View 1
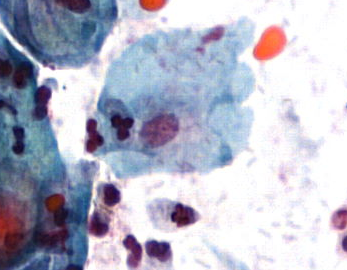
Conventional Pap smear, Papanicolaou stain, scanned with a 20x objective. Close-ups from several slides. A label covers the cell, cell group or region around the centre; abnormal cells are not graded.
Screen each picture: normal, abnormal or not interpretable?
Interpretation: no epithelial abnormality (NILM).
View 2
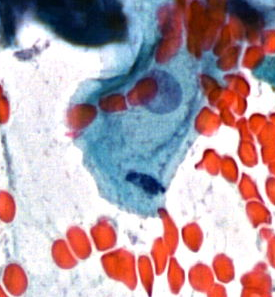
Seen here: abnormal cells (epithelial cell abnormality).
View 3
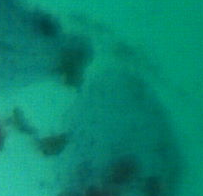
Classified as not suitable for evaluation.
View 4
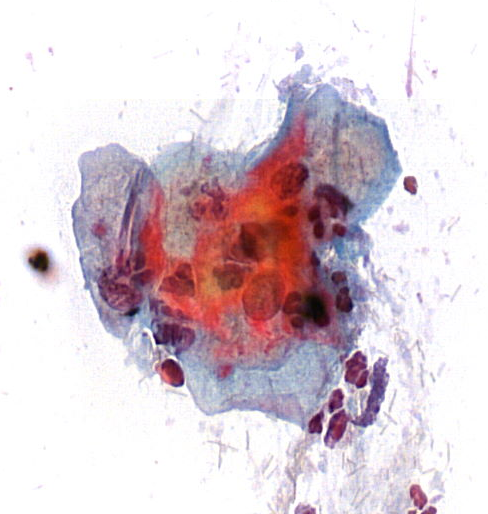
Seen here: no epithelial abnormality (NILM).
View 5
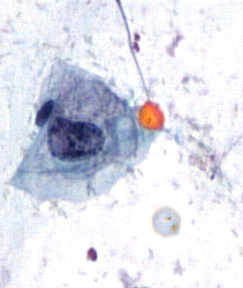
Seen here: abnormal cells (epithelial cell abnormality).
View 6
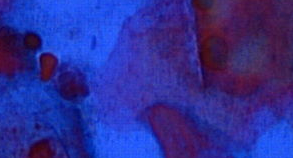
Not suitable for evaluation.
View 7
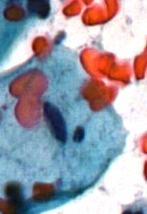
Classified as no epithelial abnormality (NILM).
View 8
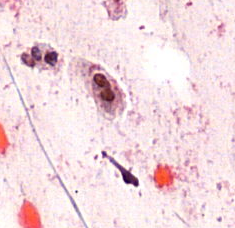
Classified as not suitable for evaluation.